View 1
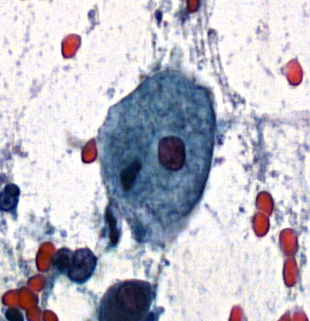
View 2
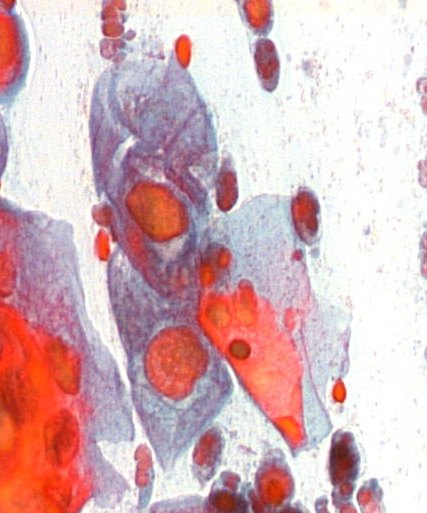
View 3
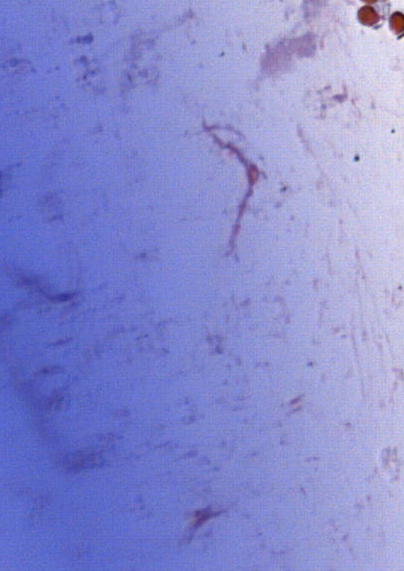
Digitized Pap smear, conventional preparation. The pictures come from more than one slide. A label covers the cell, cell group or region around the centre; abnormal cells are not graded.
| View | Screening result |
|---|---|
| 1 | normal, NILM |
| 2 | epithelial cell abnormality |
| 3 | not interpretable |